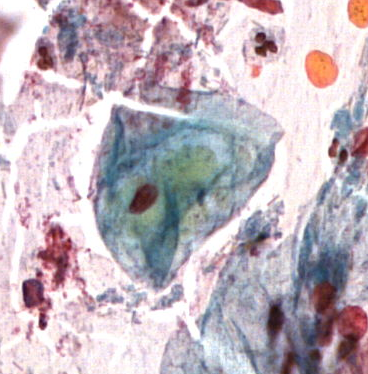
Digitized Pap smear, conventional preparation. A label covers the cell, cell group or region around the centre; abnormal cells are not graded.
Seen here: negative for intraepithelial lesion or malignancy (NILM).